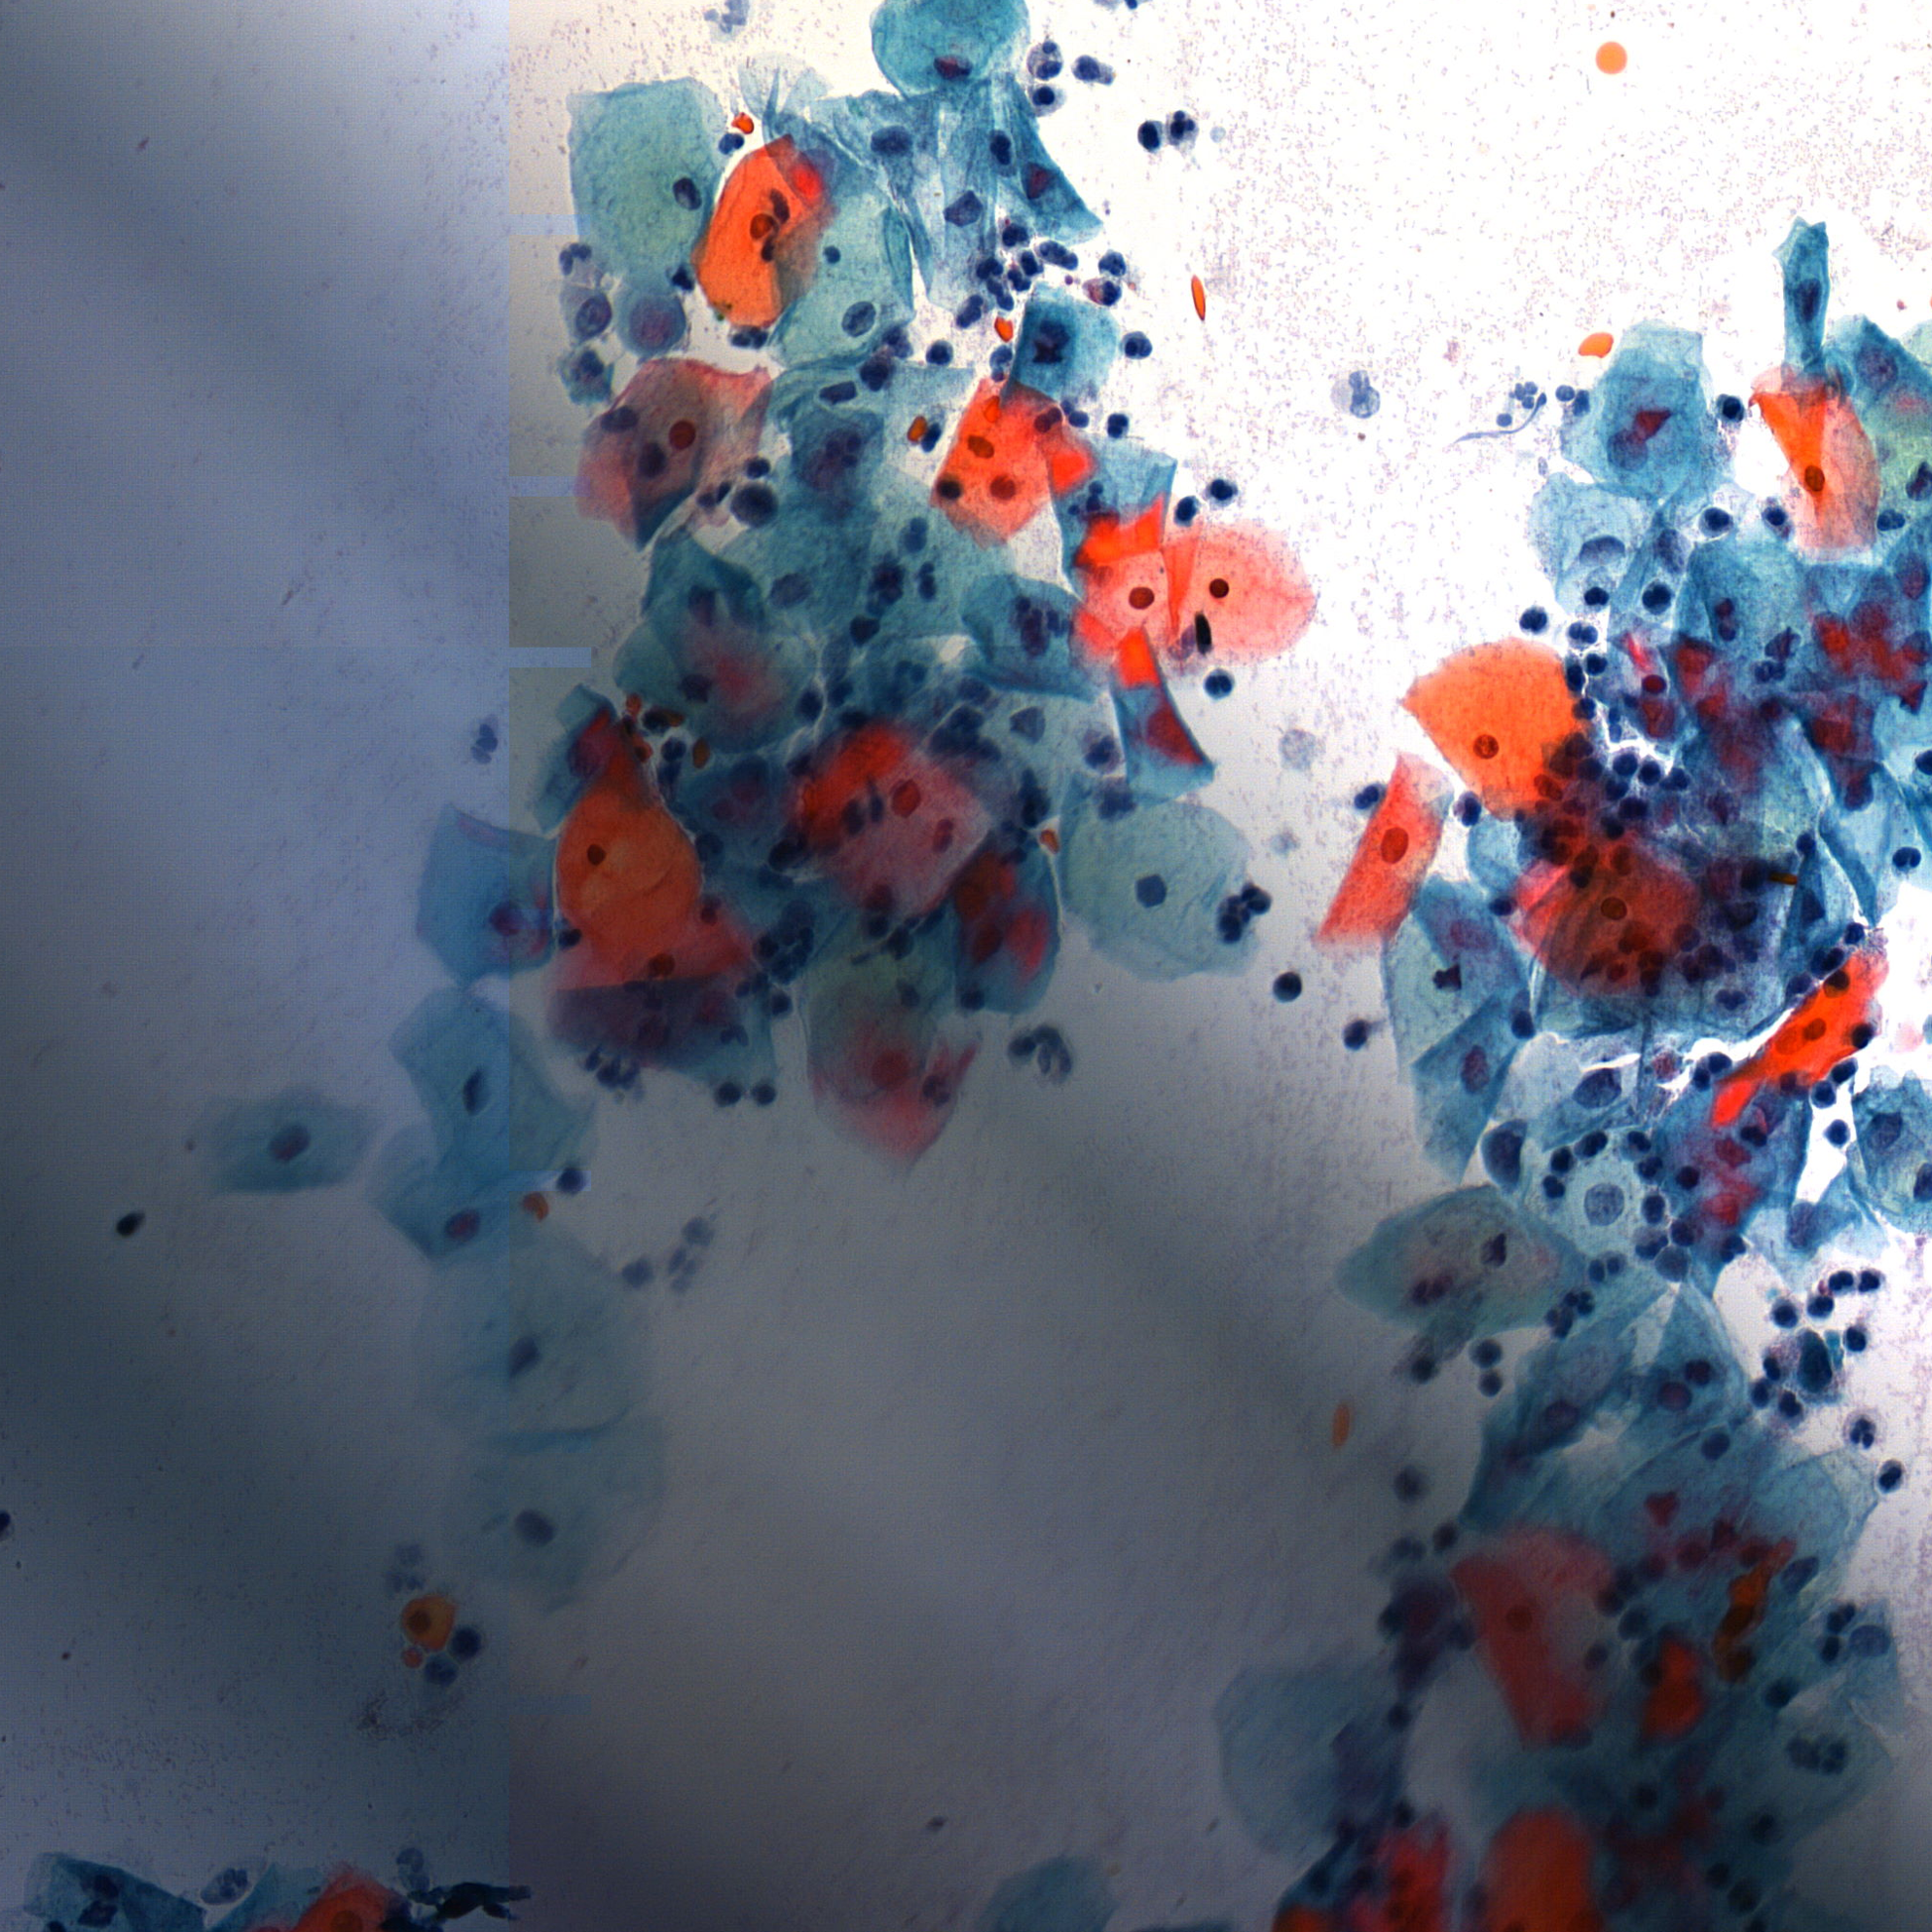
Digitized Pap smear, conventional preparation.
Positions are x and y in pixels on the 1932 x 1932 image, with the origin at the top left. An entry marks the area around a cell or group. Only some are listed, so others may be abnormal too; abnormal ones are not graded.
Abnormal epithelial cells: x=1629, y=466
Negative for intraepithelial lesion or malignancy (NILM): x=887, y=339; x=1057, y=343; x=1735, y=612; x=1504, y=733; x=669, y=856; x=1150, y=873